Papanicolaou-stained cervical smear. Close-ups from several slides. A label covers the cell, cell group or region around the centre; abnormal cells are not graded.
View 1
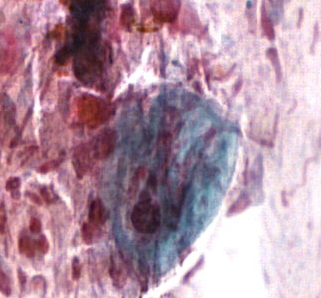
Screening result: normal cells (NILM)
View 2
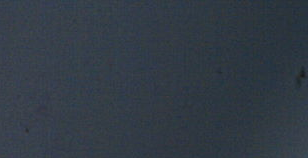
Screening result: unsuitable for assessment
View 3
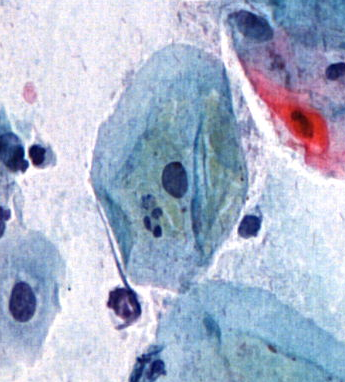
Screening result: normal cells (NILM)
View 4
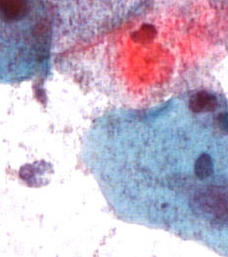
Screening result: unsuitable for assessment
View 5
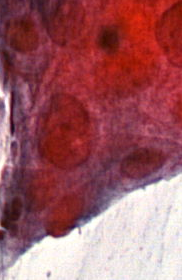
Screening result: abnormal epithelial cells
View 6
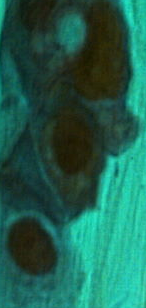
Screening result: abnormal epithelial cells
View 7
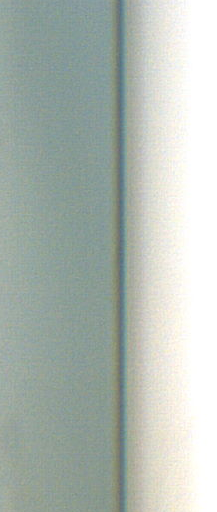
Screening result: unsuitable for assessment
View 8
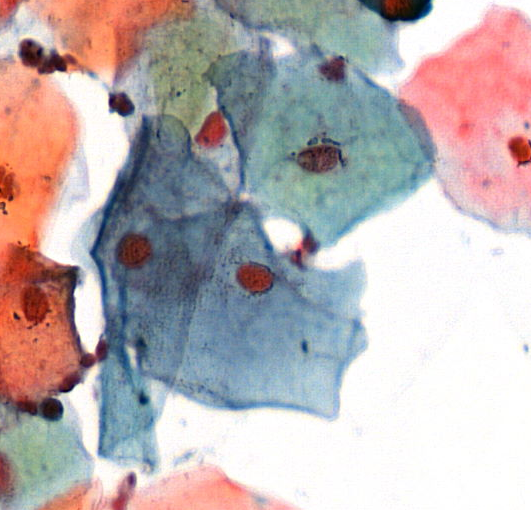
Screening result: normal cells (NILM)